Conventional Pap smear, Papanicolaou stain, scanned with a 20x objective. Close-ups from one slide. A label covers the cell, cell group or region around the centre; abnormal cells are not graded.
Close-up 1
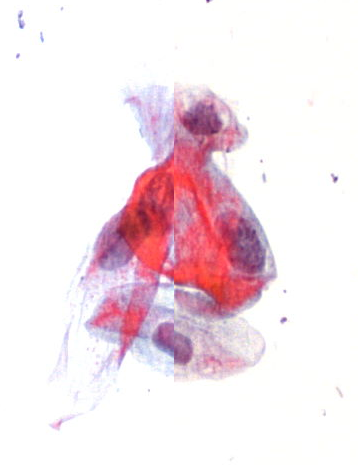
{"screening_result": "abnormal cells (epithelial cell abnormality)"}
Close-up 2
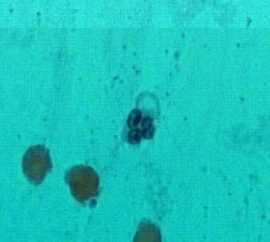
{"screening_result": "not interpretable"}
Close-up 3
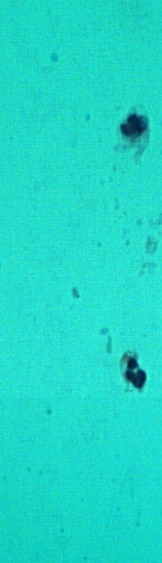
{"screening_result": "not interpretable"}